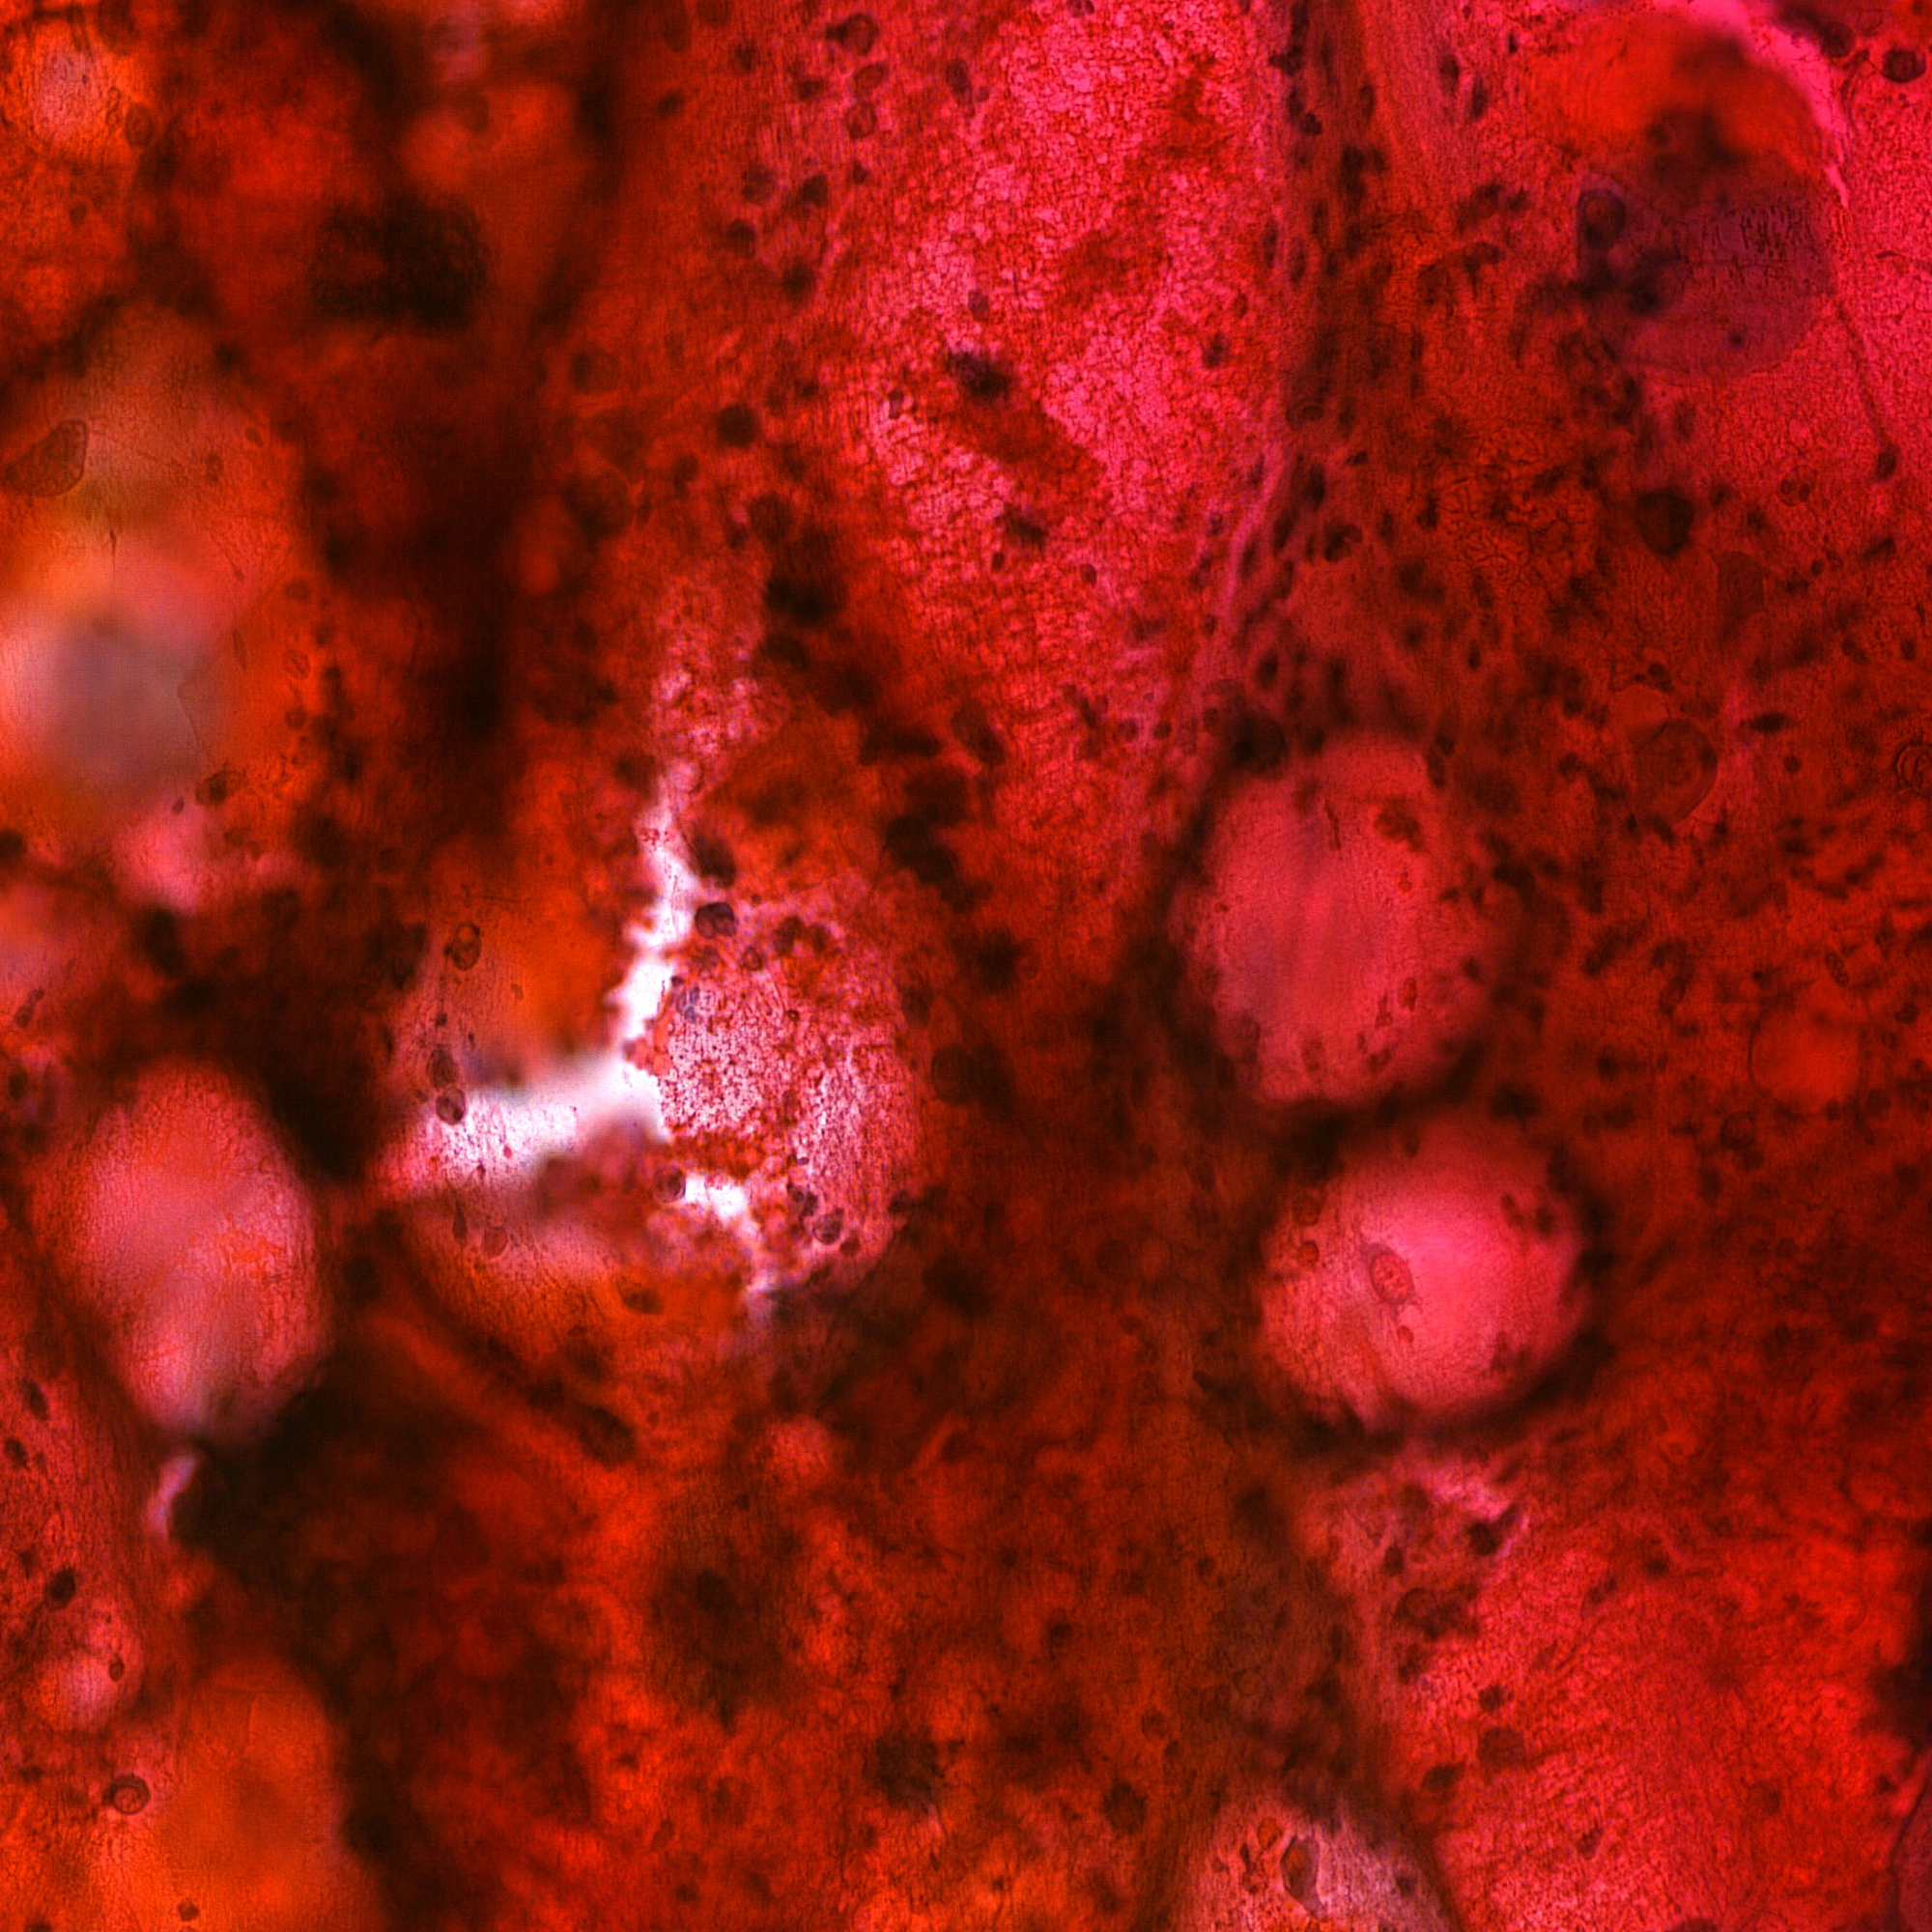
Conventional Pap smear, Papanicolaou stain, scanned with a 20x objective.
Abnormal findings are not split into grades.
Read as not suitable for evaluation.